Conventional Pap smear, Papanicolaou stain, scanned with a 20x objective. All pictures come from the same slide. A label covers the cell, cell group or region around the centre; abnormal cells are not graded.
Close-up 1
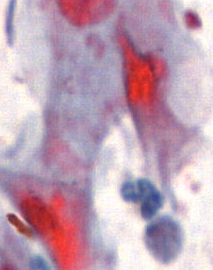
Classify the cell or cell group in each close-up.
Seen here: not suitable for evaluation.
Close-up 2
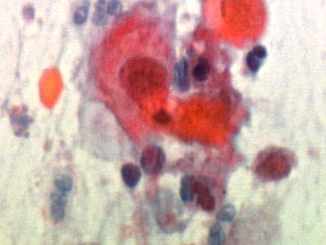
Classified as abnormal cells (epithelial cell abnormality).
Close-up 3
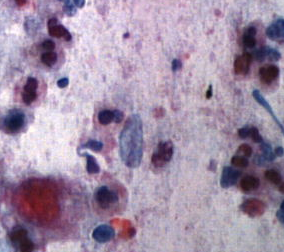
Read as not suitable for evaluation.
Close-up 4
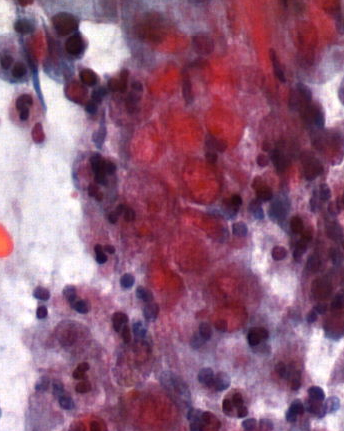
Read as abnormal cells (epithelial cell abnormality).
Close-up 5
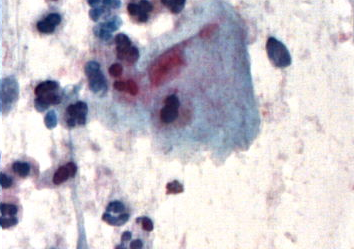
Seen here: not suitable for evaluation.